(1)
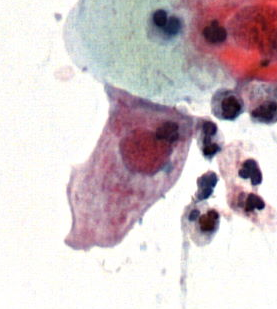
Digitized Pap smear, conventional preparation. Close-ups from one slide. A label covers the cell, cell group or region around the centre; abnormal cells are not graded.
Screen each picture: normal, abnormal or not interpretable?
Read as abnormal cells (epithelial cell abnormality).
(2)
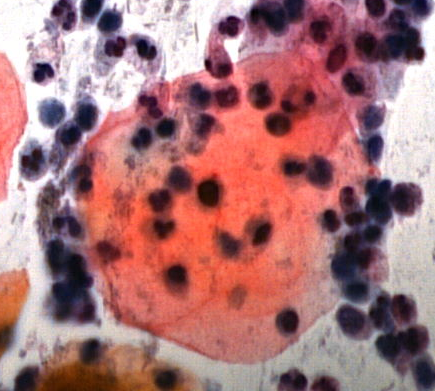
Read as no epithelial abnormality (NILM).